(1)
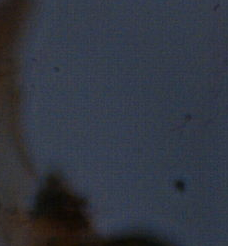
Digitized Pap smear, conventional preparation.
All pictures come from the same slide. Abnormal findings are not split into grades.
Classified as not interpretable.
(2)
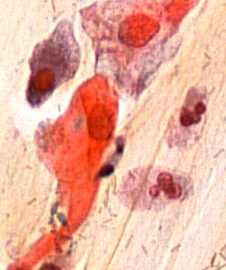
Abnormal epithelial cells.
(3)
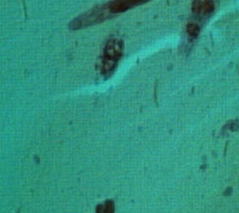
Classified as not interpretable.
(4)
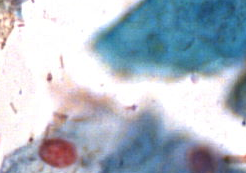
Seen here: normal, NILM.
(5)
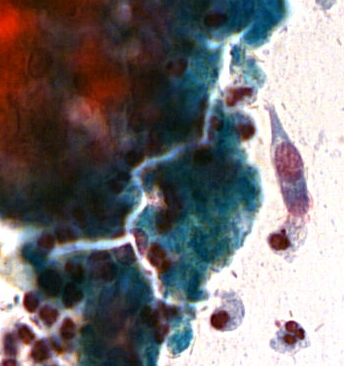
Classified as normal, NILM.
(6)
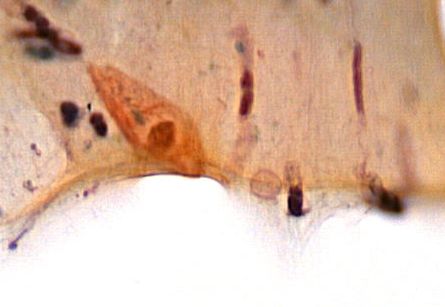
Seen here: normal, NILM.
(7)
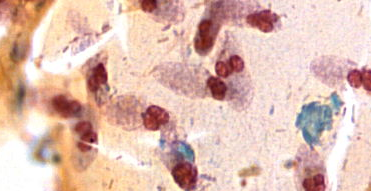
Normal, NILM.
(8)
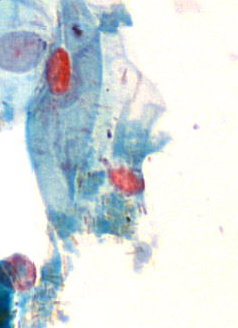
Normal, NILM.